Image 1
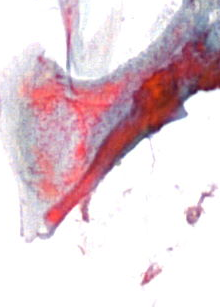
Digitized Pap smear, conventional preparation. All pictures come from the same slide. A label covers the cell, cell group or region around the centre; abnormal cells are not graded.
Classified as not suitable for evaluation.
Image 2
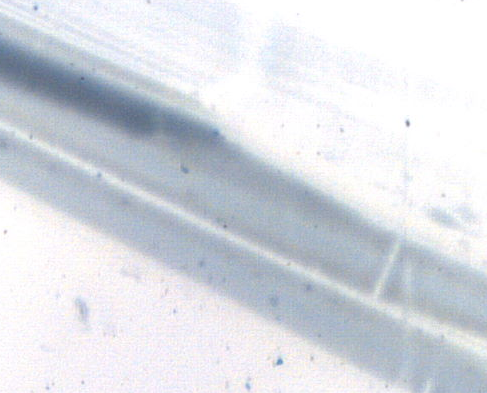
Seen here: not suitable for evaluation.
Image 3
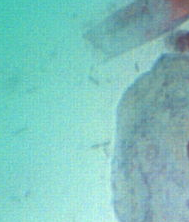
Not suitable for evaluation.